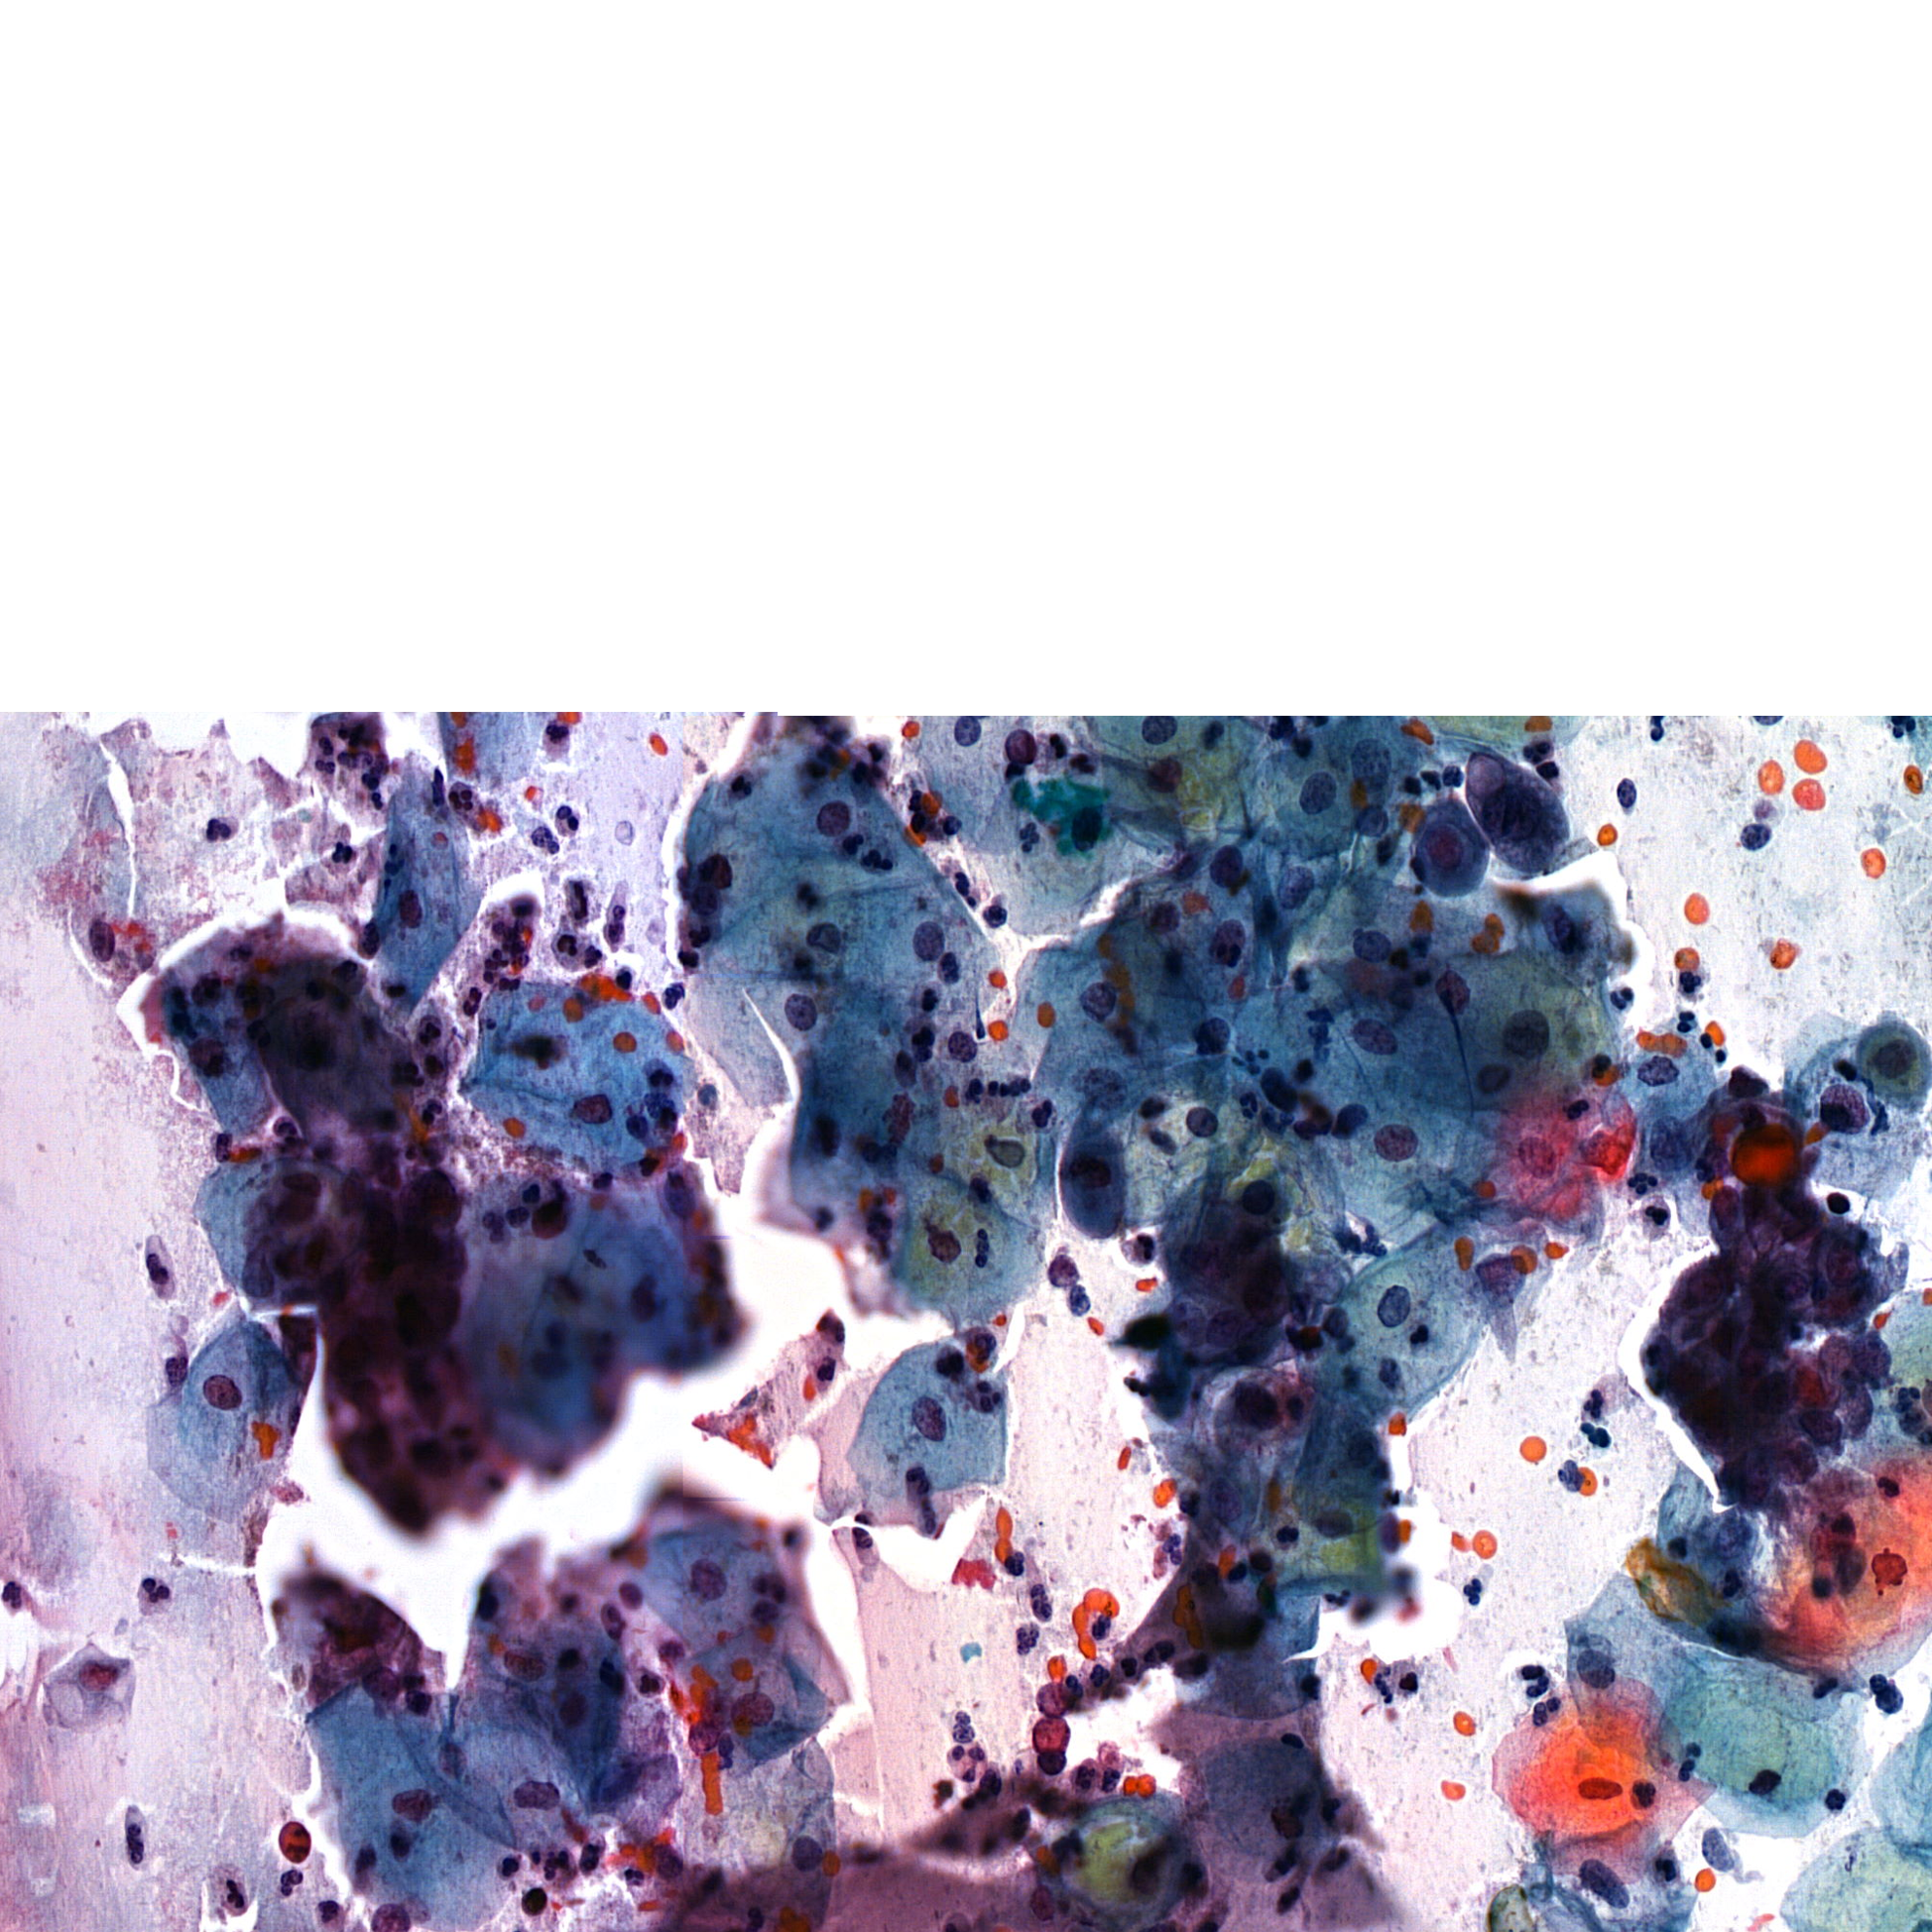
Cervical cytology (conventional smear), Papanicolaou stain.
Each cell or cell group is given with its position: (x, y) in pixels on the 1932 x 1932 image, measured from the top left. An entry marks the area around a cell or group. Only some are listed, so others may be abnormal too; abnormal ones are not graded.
Abnormal cells (epithelial cell abnormality): (1751, 1291)
Normal cells (NILM): (422, 878); (925, 1446); (1865, 1551); (612, 1652); (446, 1751); (241, 1779)